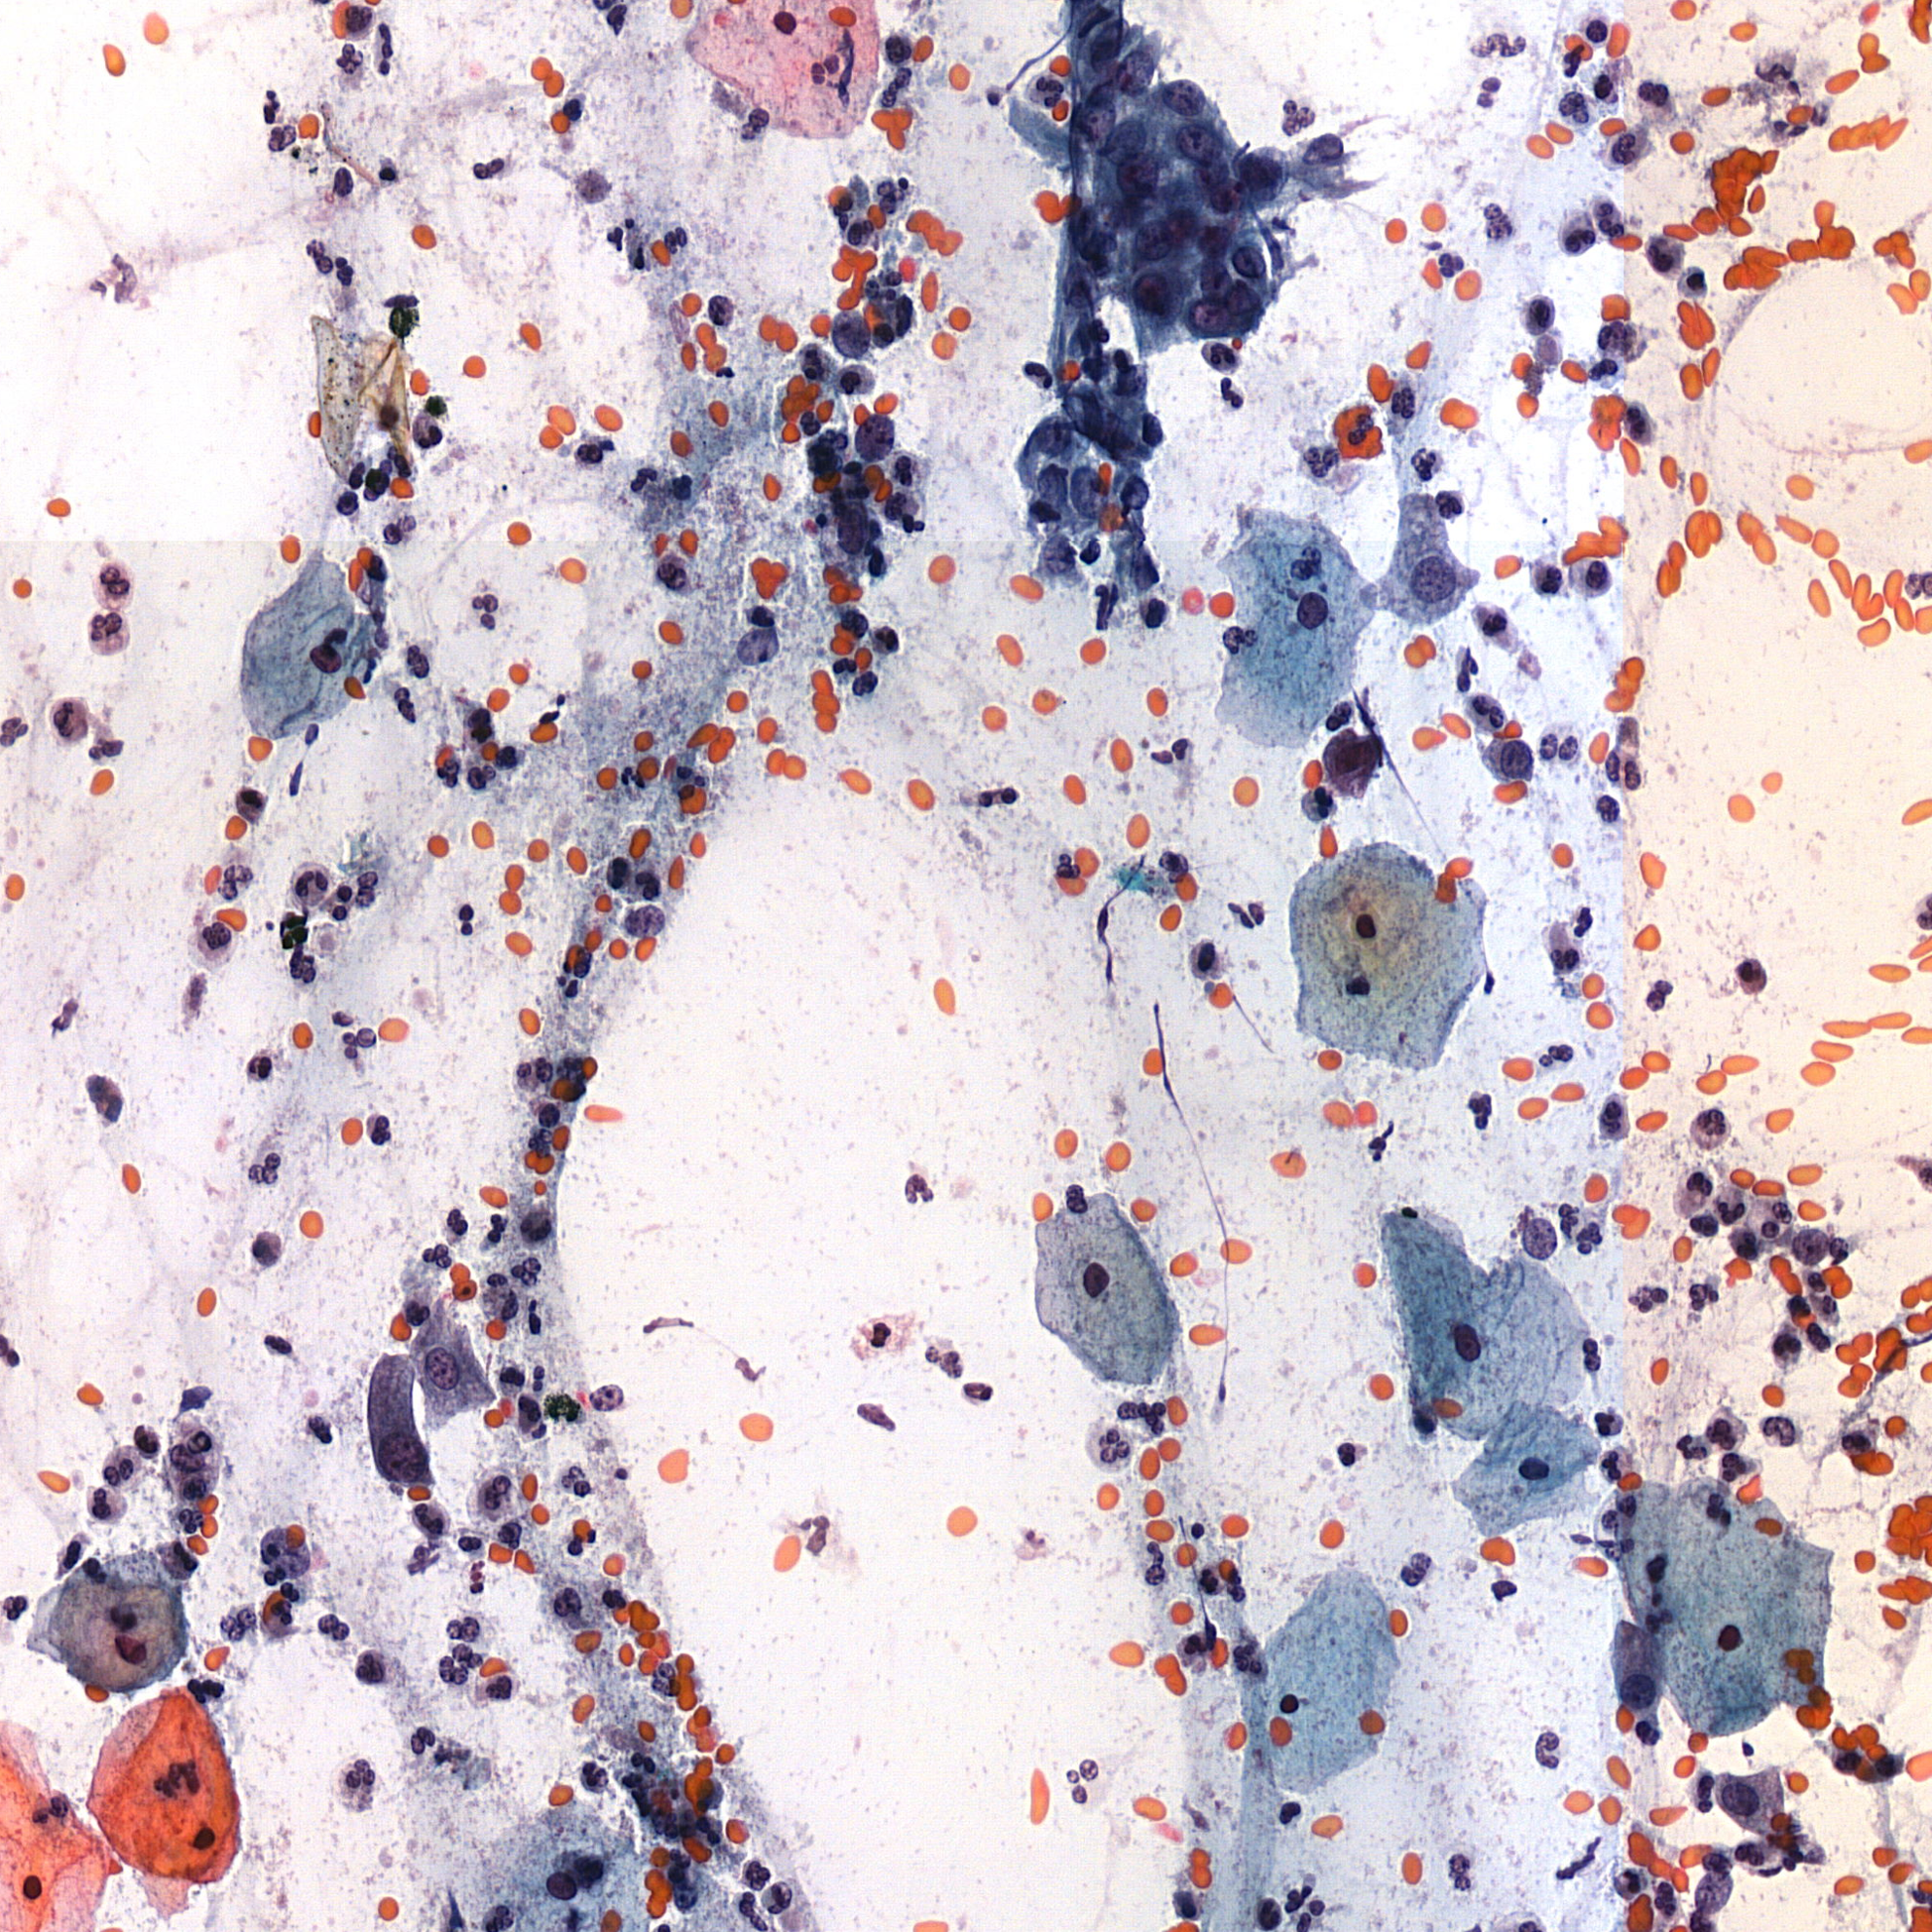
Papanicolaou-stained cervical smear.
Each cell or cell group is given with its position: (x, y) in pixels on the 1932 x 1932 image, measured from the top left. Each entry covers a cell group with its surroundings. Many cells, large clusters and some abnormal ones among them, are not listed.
Normal cells (NILM) at (801, 67)
Not interpretable at (379, 403)
Normal cells (NILM) at (287, 657)
Normal cells (NILM) at (1383, 952)
Normal cells (NILM) at (1104, 1286)
Normal cells (NILM) at (1314, 1693)
Not interpretable at (1923, 1920)